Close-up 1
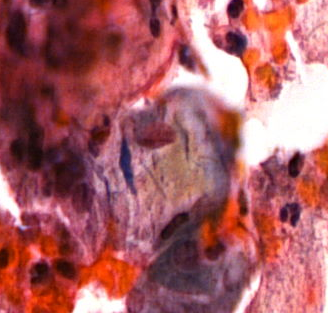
Papanicolaou-stained cervical smear.
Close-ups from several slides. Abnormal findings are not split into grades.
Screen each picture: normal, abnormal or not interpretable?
Seen here: unsuitable for assessment.
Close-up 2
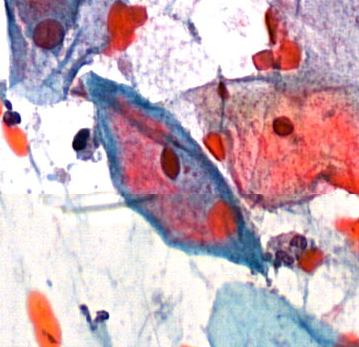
Interpretation: no epithelial abnormality (NILM).
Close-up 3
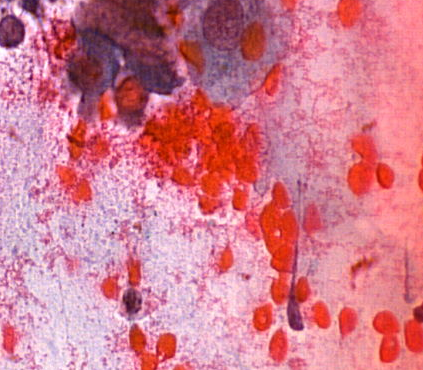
Seen here: abnormal epithelial cells.
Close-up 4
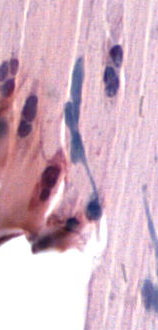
Seen here: unsuitable for assessment.
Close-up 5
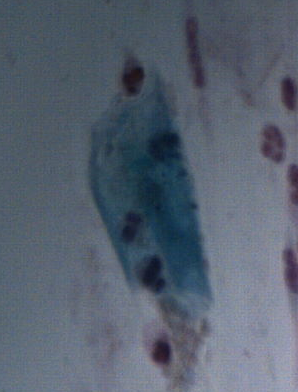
Classified as no epithelial abnormality (NILM).
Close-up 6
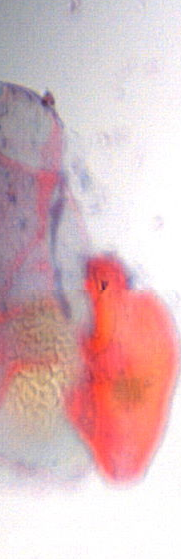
Seen here: unsuitable for assessment.
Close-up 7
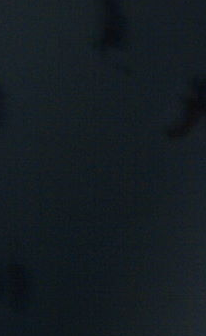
Unsuitable for assessment.
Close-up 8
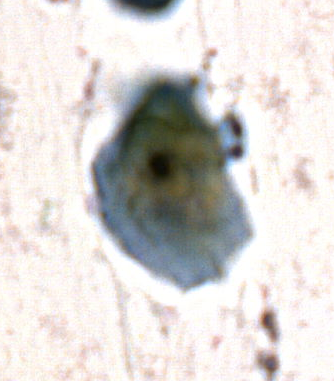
Classified as unsuitable for assessment.